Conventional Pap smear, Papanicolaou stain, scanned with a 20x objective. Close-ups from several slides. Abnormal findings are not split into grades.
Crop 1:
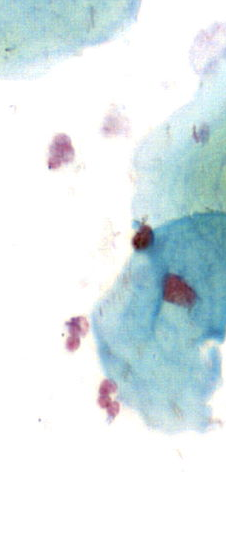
{"screening_result": "normal cells (NILM)"}
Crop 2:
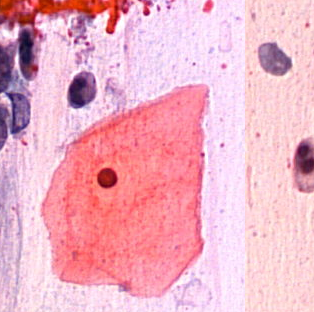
{"screening_result": "normal cells (NILM)"}
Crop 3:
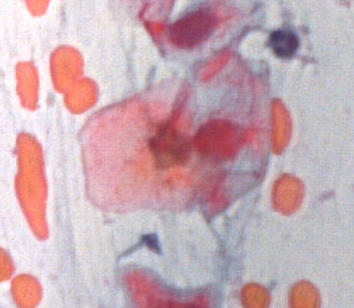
{"screening_result": "abnormal cells (epithelial cell abnormality)"}
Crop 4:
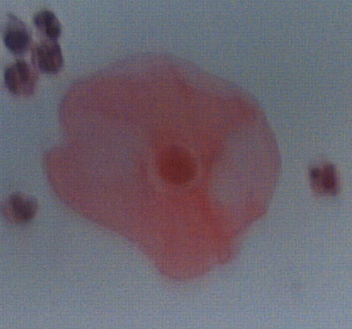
{"screening_result": "normal cells (NILM)"}
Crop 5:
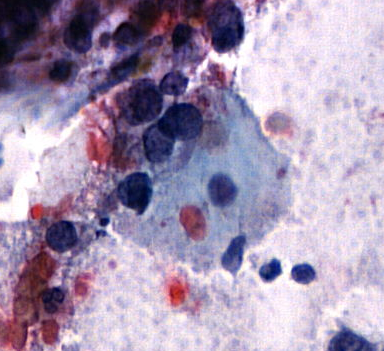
{"screening_result": "normal cells (NILM)"}
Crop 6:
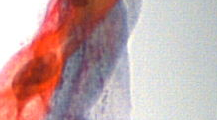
{"screening_result": "abnormal cells (epithelial cell abnormality)"}
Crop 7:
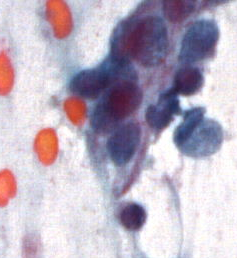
{"screening_result": "abnormal cells (epithelial cell abnormality)"}
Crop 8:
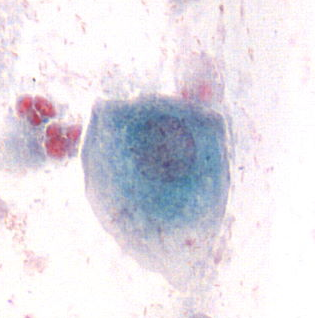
{"screening_result": "abnormal cells (epithelial cell abnormality)"}